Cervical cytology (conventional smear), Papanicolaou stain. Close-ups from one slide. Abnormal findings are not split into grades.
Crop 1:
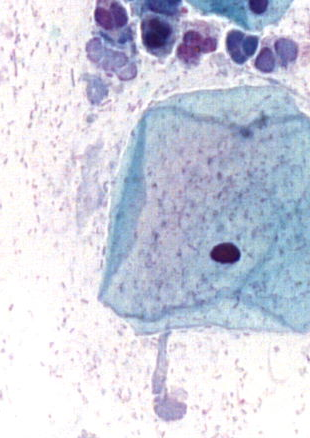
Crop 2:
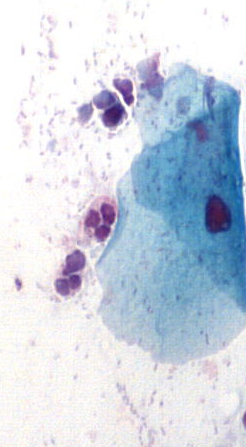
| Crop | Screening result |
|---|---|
| 1 | normal, NILM |
| 2 | normal, NILM |